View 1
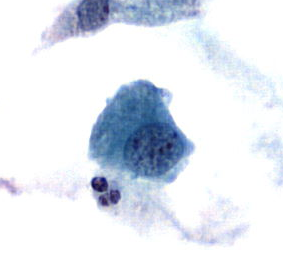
Digitized Pap smear, conventional preparation.
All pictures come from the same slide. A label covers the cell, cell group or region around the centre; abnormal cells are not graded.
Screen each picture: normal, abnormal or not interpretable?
Read as no epithelial abnormality (NILM).
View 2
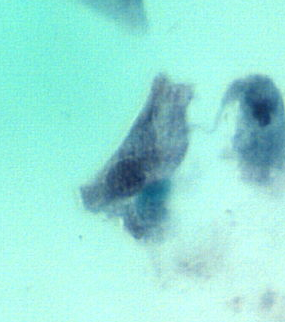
Read as no epithelial abnormality (NILM).
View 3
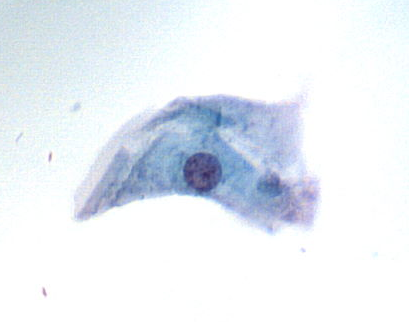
Read as no epithelial abnormality (NILM).
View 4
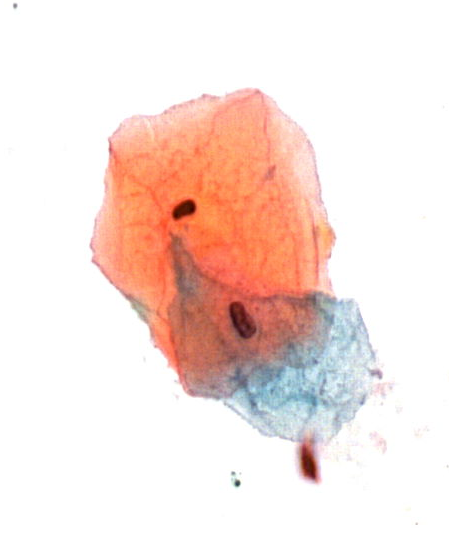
Read as no epithelial abnormality (NILM).
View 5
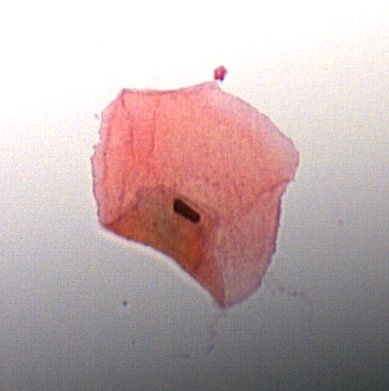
Classified as no epithelial abnormality (NILM).